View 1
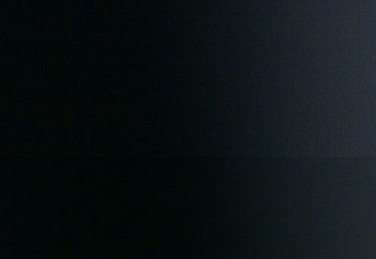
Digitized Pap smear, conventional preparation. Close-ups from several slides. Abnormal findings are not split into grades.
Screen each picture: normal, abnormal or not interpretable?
Interpretation: not suitable for evaluation.
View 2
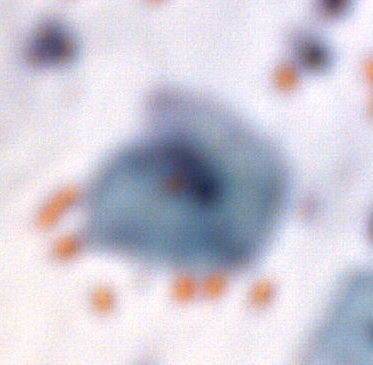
Not suitable for evaluation.
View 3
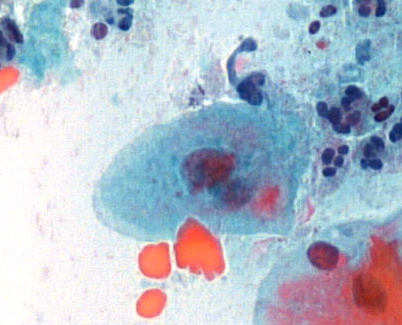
Read as negative for intraepithelial lesion or malignancy (NILM).
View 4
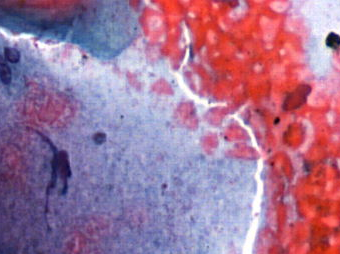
Seen here: not suitable for evaluation.
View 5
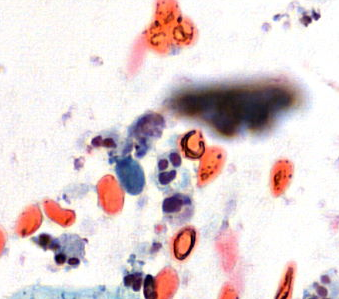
Seen here: not suitable for evaluation.
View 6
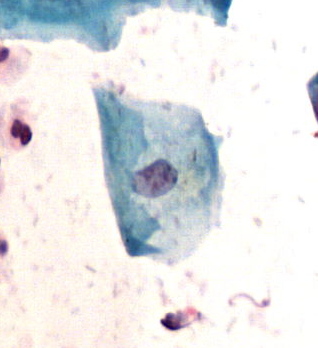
Negative for intraepithelial lesion or malignancy (NILM).
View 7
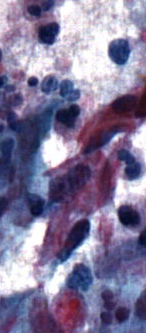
Interpretation: not suitable for evaluation.
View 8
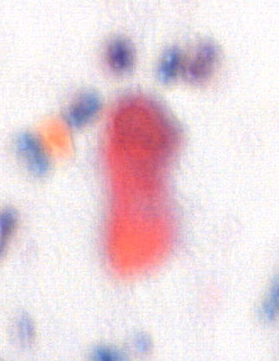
Interpretation: not suitable for evaluation.